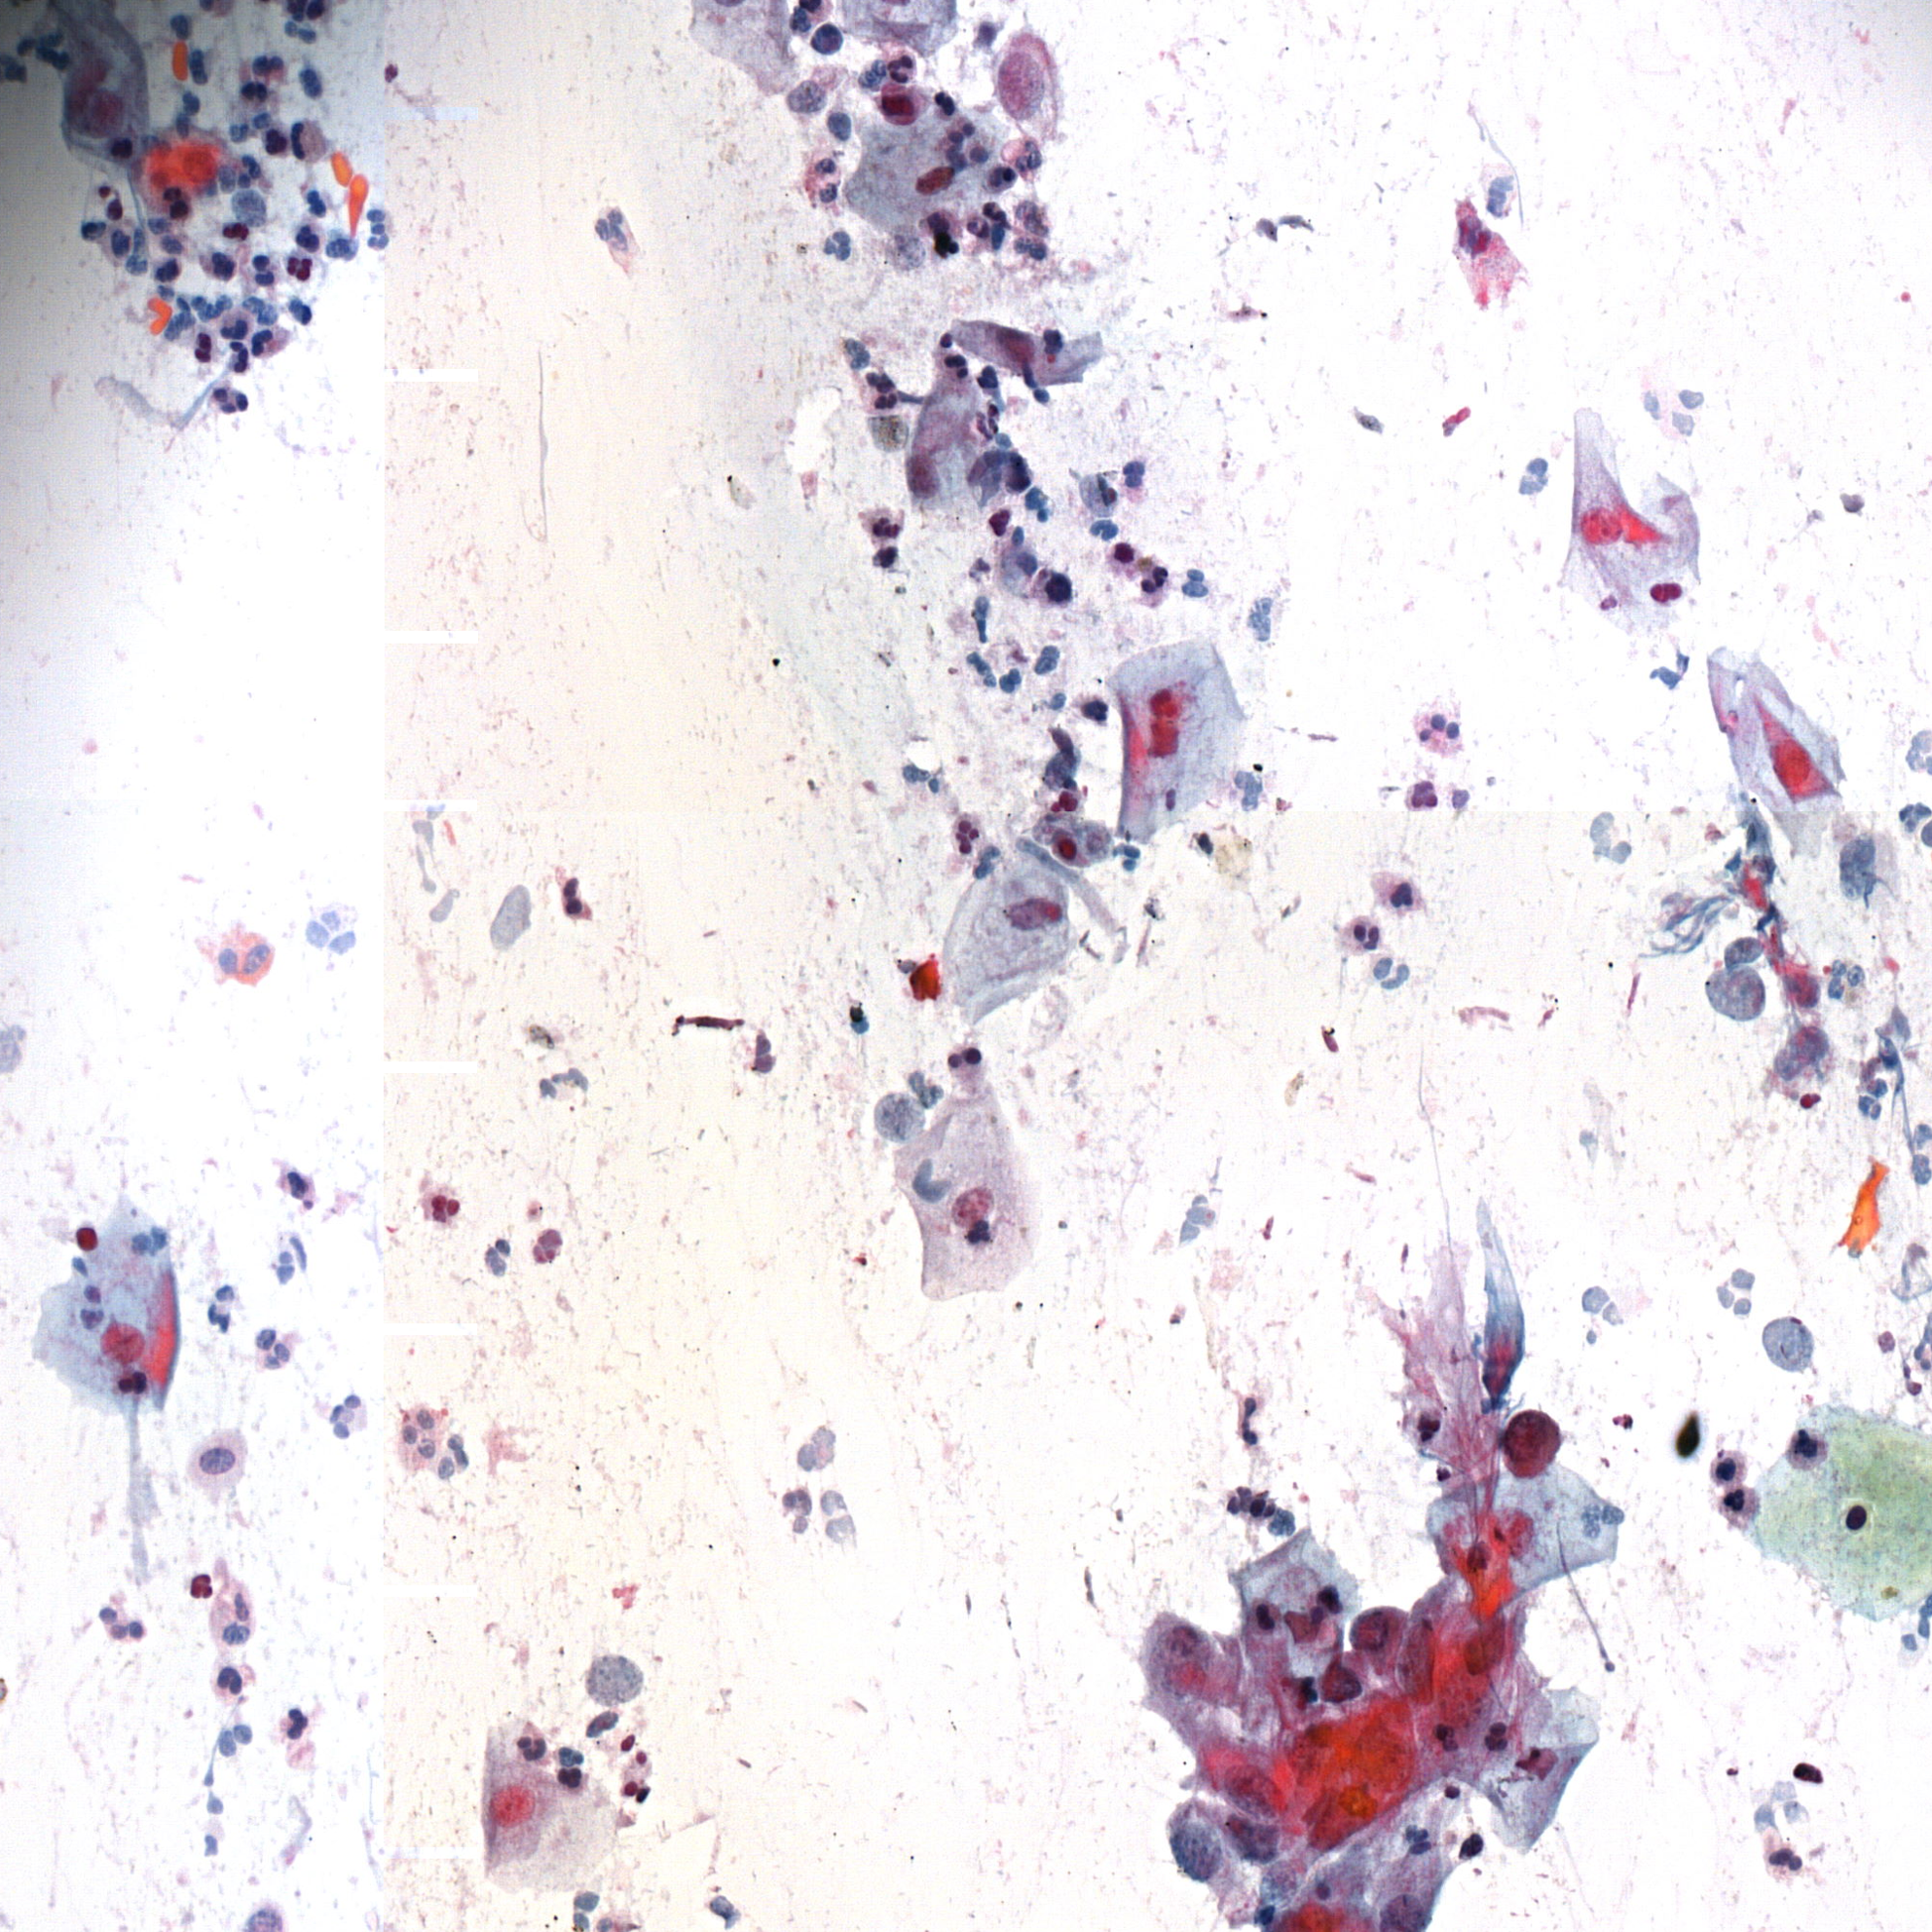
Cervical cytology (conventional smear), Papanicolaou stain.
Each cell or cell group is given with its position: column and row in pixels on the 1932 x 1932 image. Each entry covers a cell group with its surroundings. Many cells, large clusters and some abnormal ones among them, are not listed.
Abnormal cells (epithelial cell abnormality): column 1170, row 695
No epithelial abnormality (NILM): column 976, row 1223; column 537, row 1789